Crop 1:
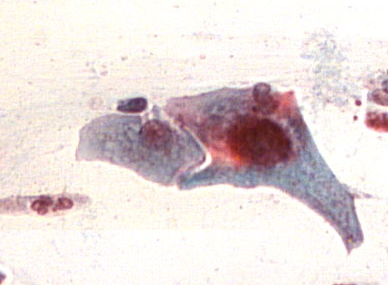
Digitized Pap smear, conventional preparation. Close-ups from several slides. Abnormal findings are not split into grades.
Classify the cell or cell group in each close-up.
Read as abnormal epithelial cells.
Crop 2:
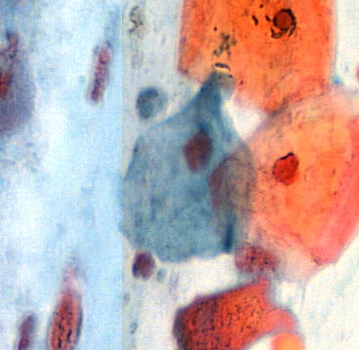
Seen here: normal, NILM.
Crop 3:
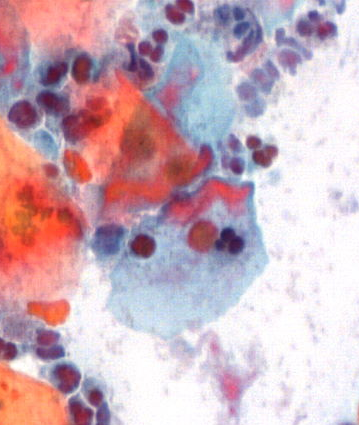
Read as normal, NILM.
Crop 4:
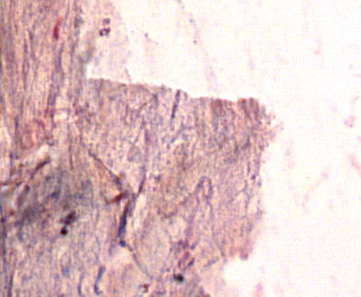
Read as not interpretable.
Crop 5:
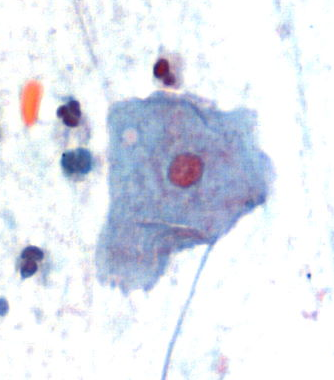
Seen here: normal, NILM.